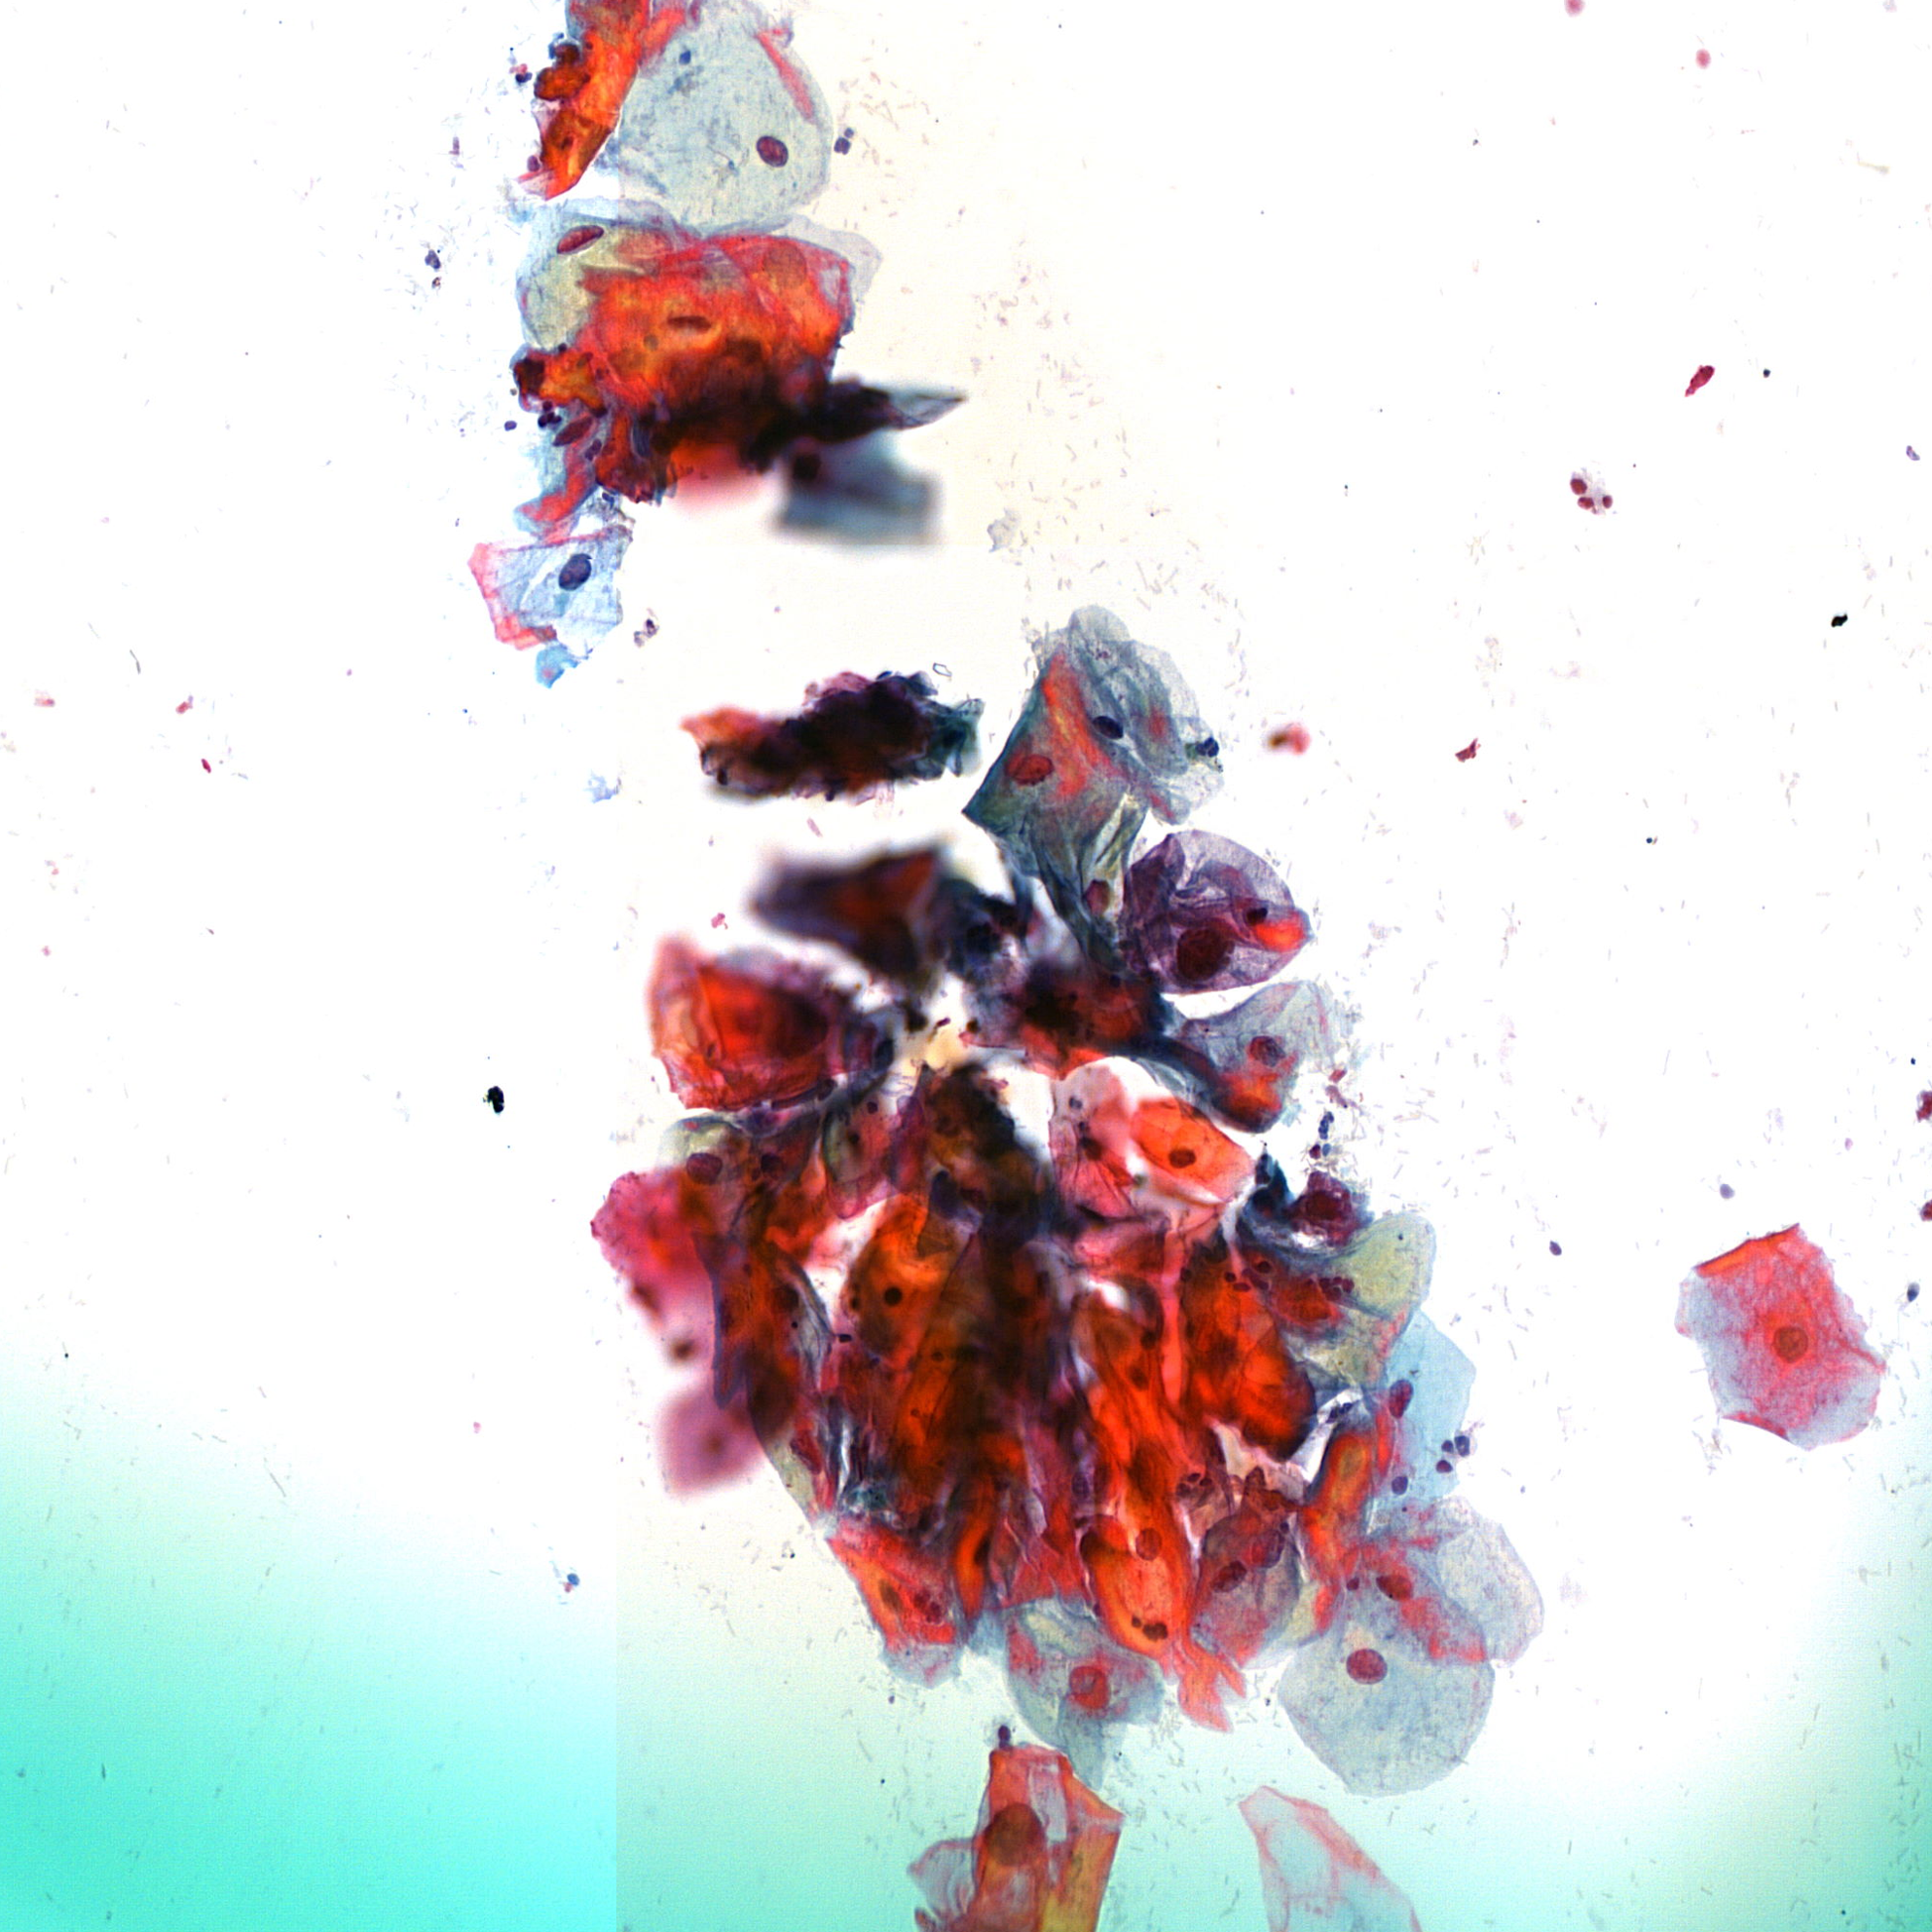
Cervical cytology (conventional smear), Papanicolaou stain.
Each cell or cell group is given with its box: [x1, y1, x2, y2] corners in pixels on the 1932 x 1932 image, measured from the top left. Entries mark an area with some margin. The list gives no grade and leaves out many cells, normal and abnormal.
Not suitable for evaluation at [907, 1780, 1115, 1932]